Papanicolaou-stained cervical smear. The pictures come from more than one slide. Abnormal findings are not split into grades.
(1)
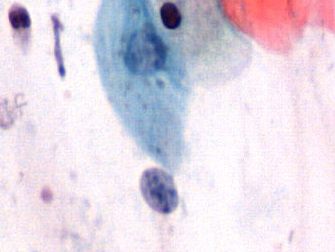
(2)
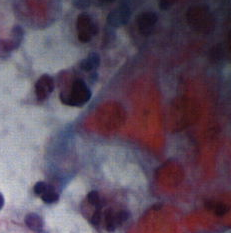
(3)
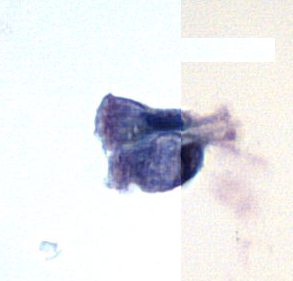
Image 1: not interpretable
Image 2: not interpretable
Image 3: normal cells (NILM)